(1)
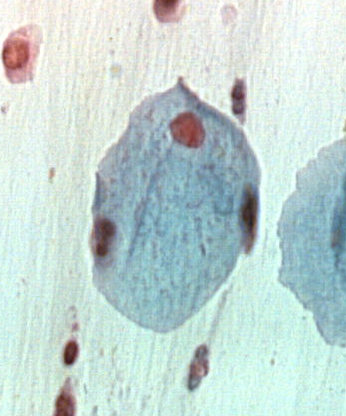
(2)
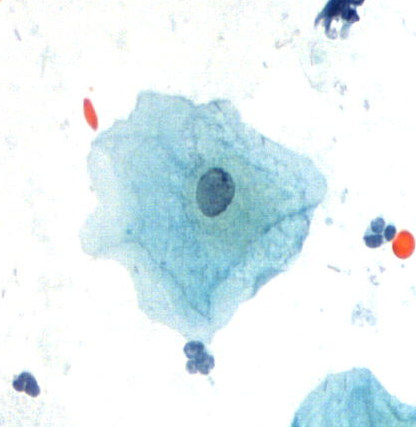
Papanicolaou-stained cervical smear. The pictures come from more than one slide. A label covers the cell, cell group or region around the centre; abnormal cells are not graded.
Image 1: no epithelial abnormality (NILM)
Image 2: no epithelial abnormality (NILM)